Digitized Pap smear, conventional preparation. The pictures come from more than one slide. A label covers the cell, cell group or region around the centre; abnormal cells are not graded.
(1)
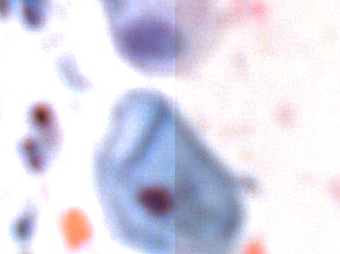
Classified as unsuitable for assessment.
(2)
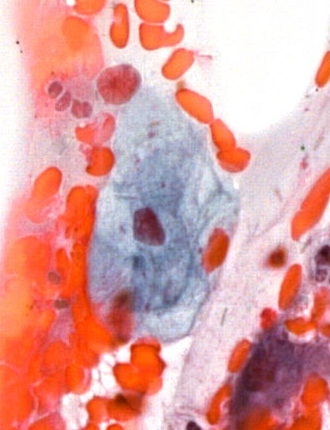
Interpretation: normal, NILM.